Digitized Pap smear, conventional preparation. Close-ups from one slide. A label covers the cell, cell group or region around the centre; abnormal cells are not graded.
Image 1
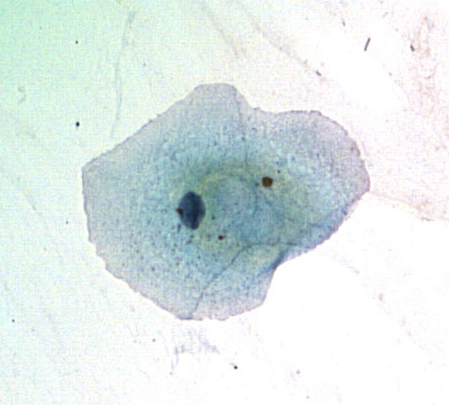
{"screening_result": "normal cells (NILM)"}
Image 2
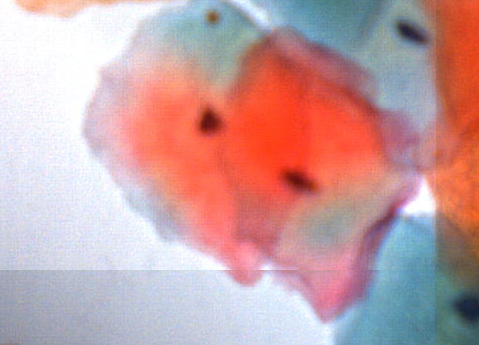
{"screening_result": "normal cells (NILM)"}